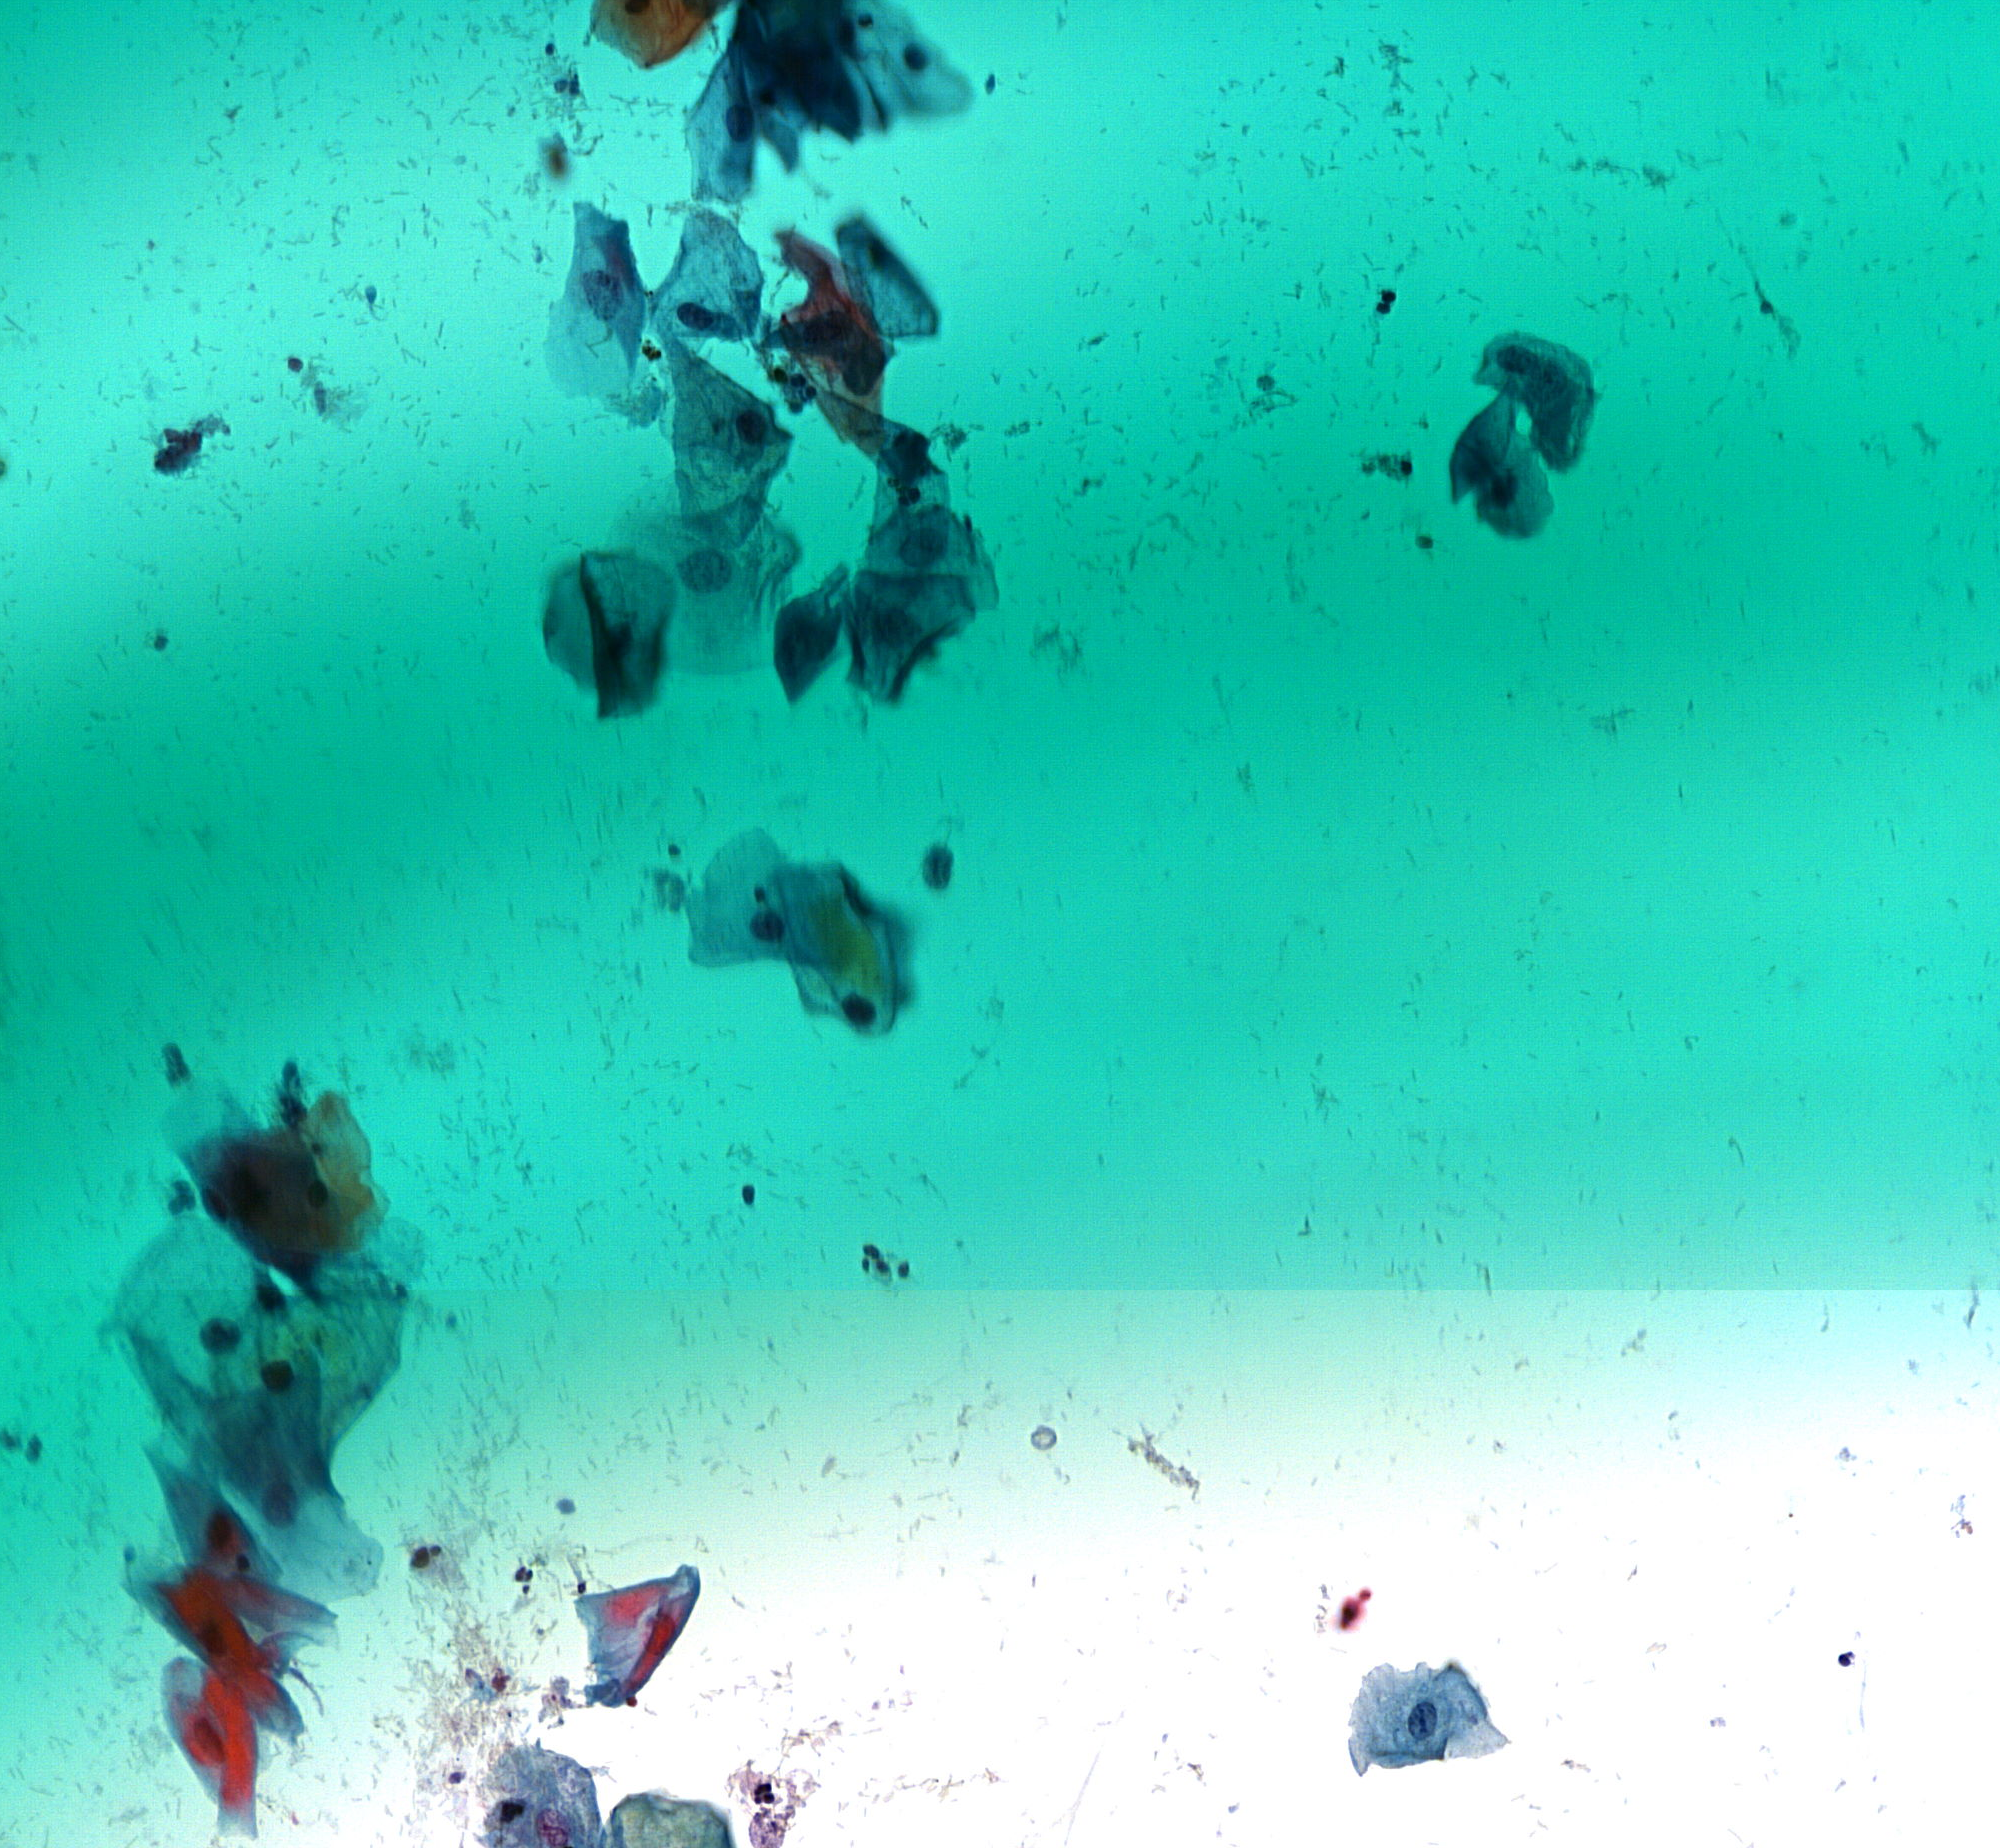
Conventional Pap smear, Papanicolaou stain, scanned with a 20x objective.
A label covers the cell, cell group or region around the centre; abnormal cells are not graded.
Screening result: unsuitable for assessment